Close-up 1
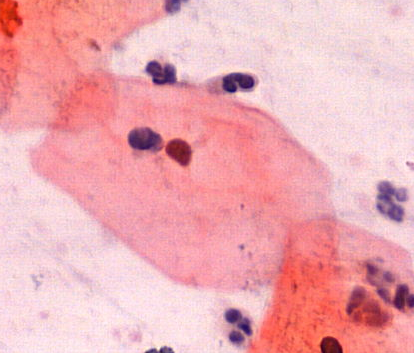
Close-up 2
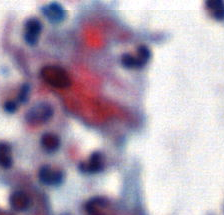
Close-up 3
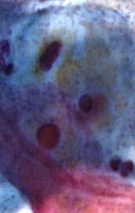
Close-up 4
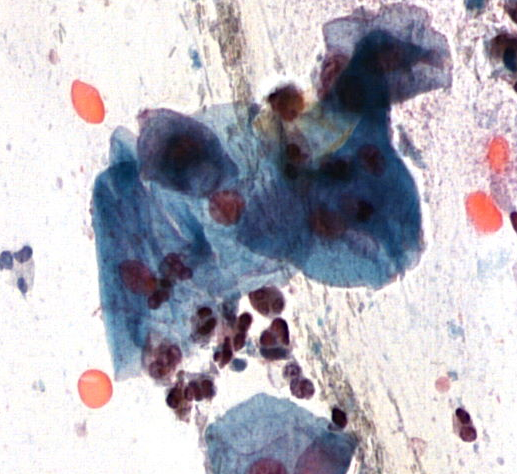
Cervical cytology (conventional smear), Papanicolaou stain.
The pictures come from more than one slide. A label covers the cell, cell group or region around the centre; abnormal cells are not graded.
Close-up 1: negative for intraepithelial lesion or malignancy (NILM)
Close-up 2: not interpretable
Close-up 3: negative for intraepithelial lesion or malignancy (NILM)
Close-up 4: negative for intraepithelial lesion or malignancy (NILM)